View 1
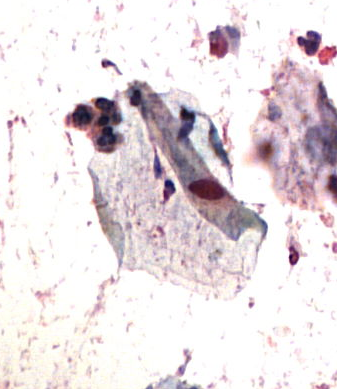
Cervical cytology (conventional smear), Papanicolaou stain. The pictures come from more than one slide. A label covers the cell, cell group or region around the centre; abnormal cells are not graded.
Negative for intraepithelial lesion or malignancy (NILM).
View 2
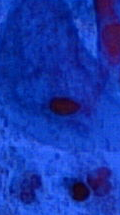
Seen here: not interpretable.
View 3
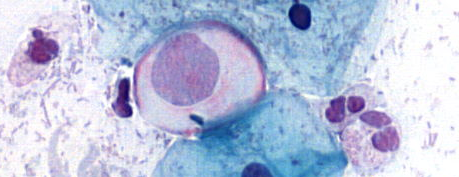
Classified as abnormal epithelial cells.
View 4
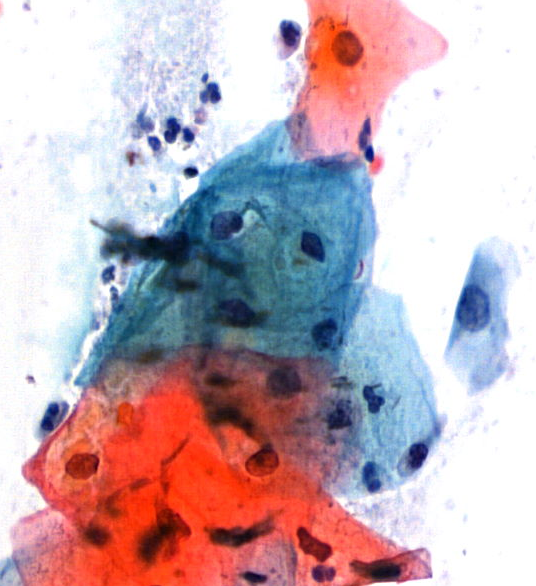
Read as negative for intraepithelial lesion or malignancy (NILM).
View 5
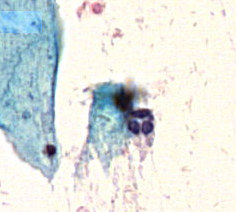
Not interpretable.
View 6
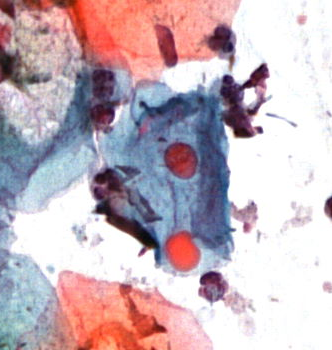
Seen here: negative for intraepithelial lesion or malignancy (NILM).
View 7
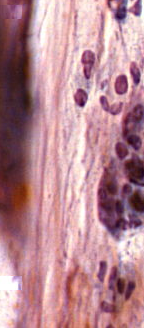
Seen here: not interpretable.
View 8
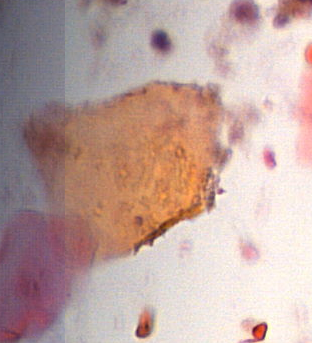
Interpretation: not interpretable.